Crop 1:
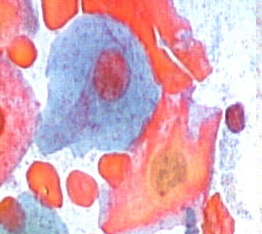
Digitized Pap smear, conventional preparation.
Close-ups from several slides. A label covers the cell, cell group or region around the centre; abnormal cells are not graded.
Screening result: no epithelial abnormality (NILM)
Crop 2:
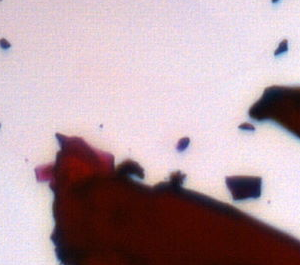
Screening result: not interpretable
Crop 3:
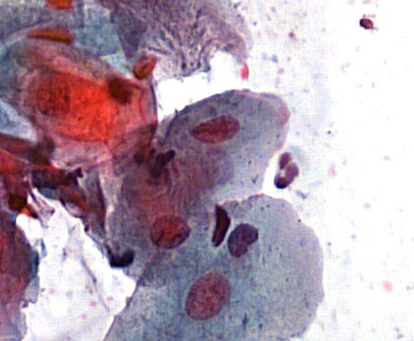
Screening result: no epithelial abnormality (NILM)
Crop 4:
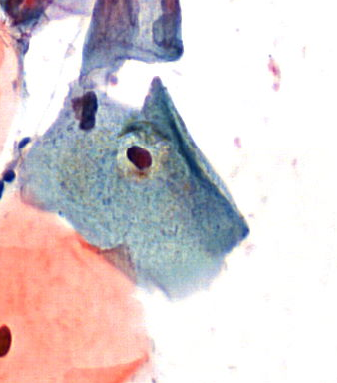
Screening result: no epithelial abnormality (NILM)